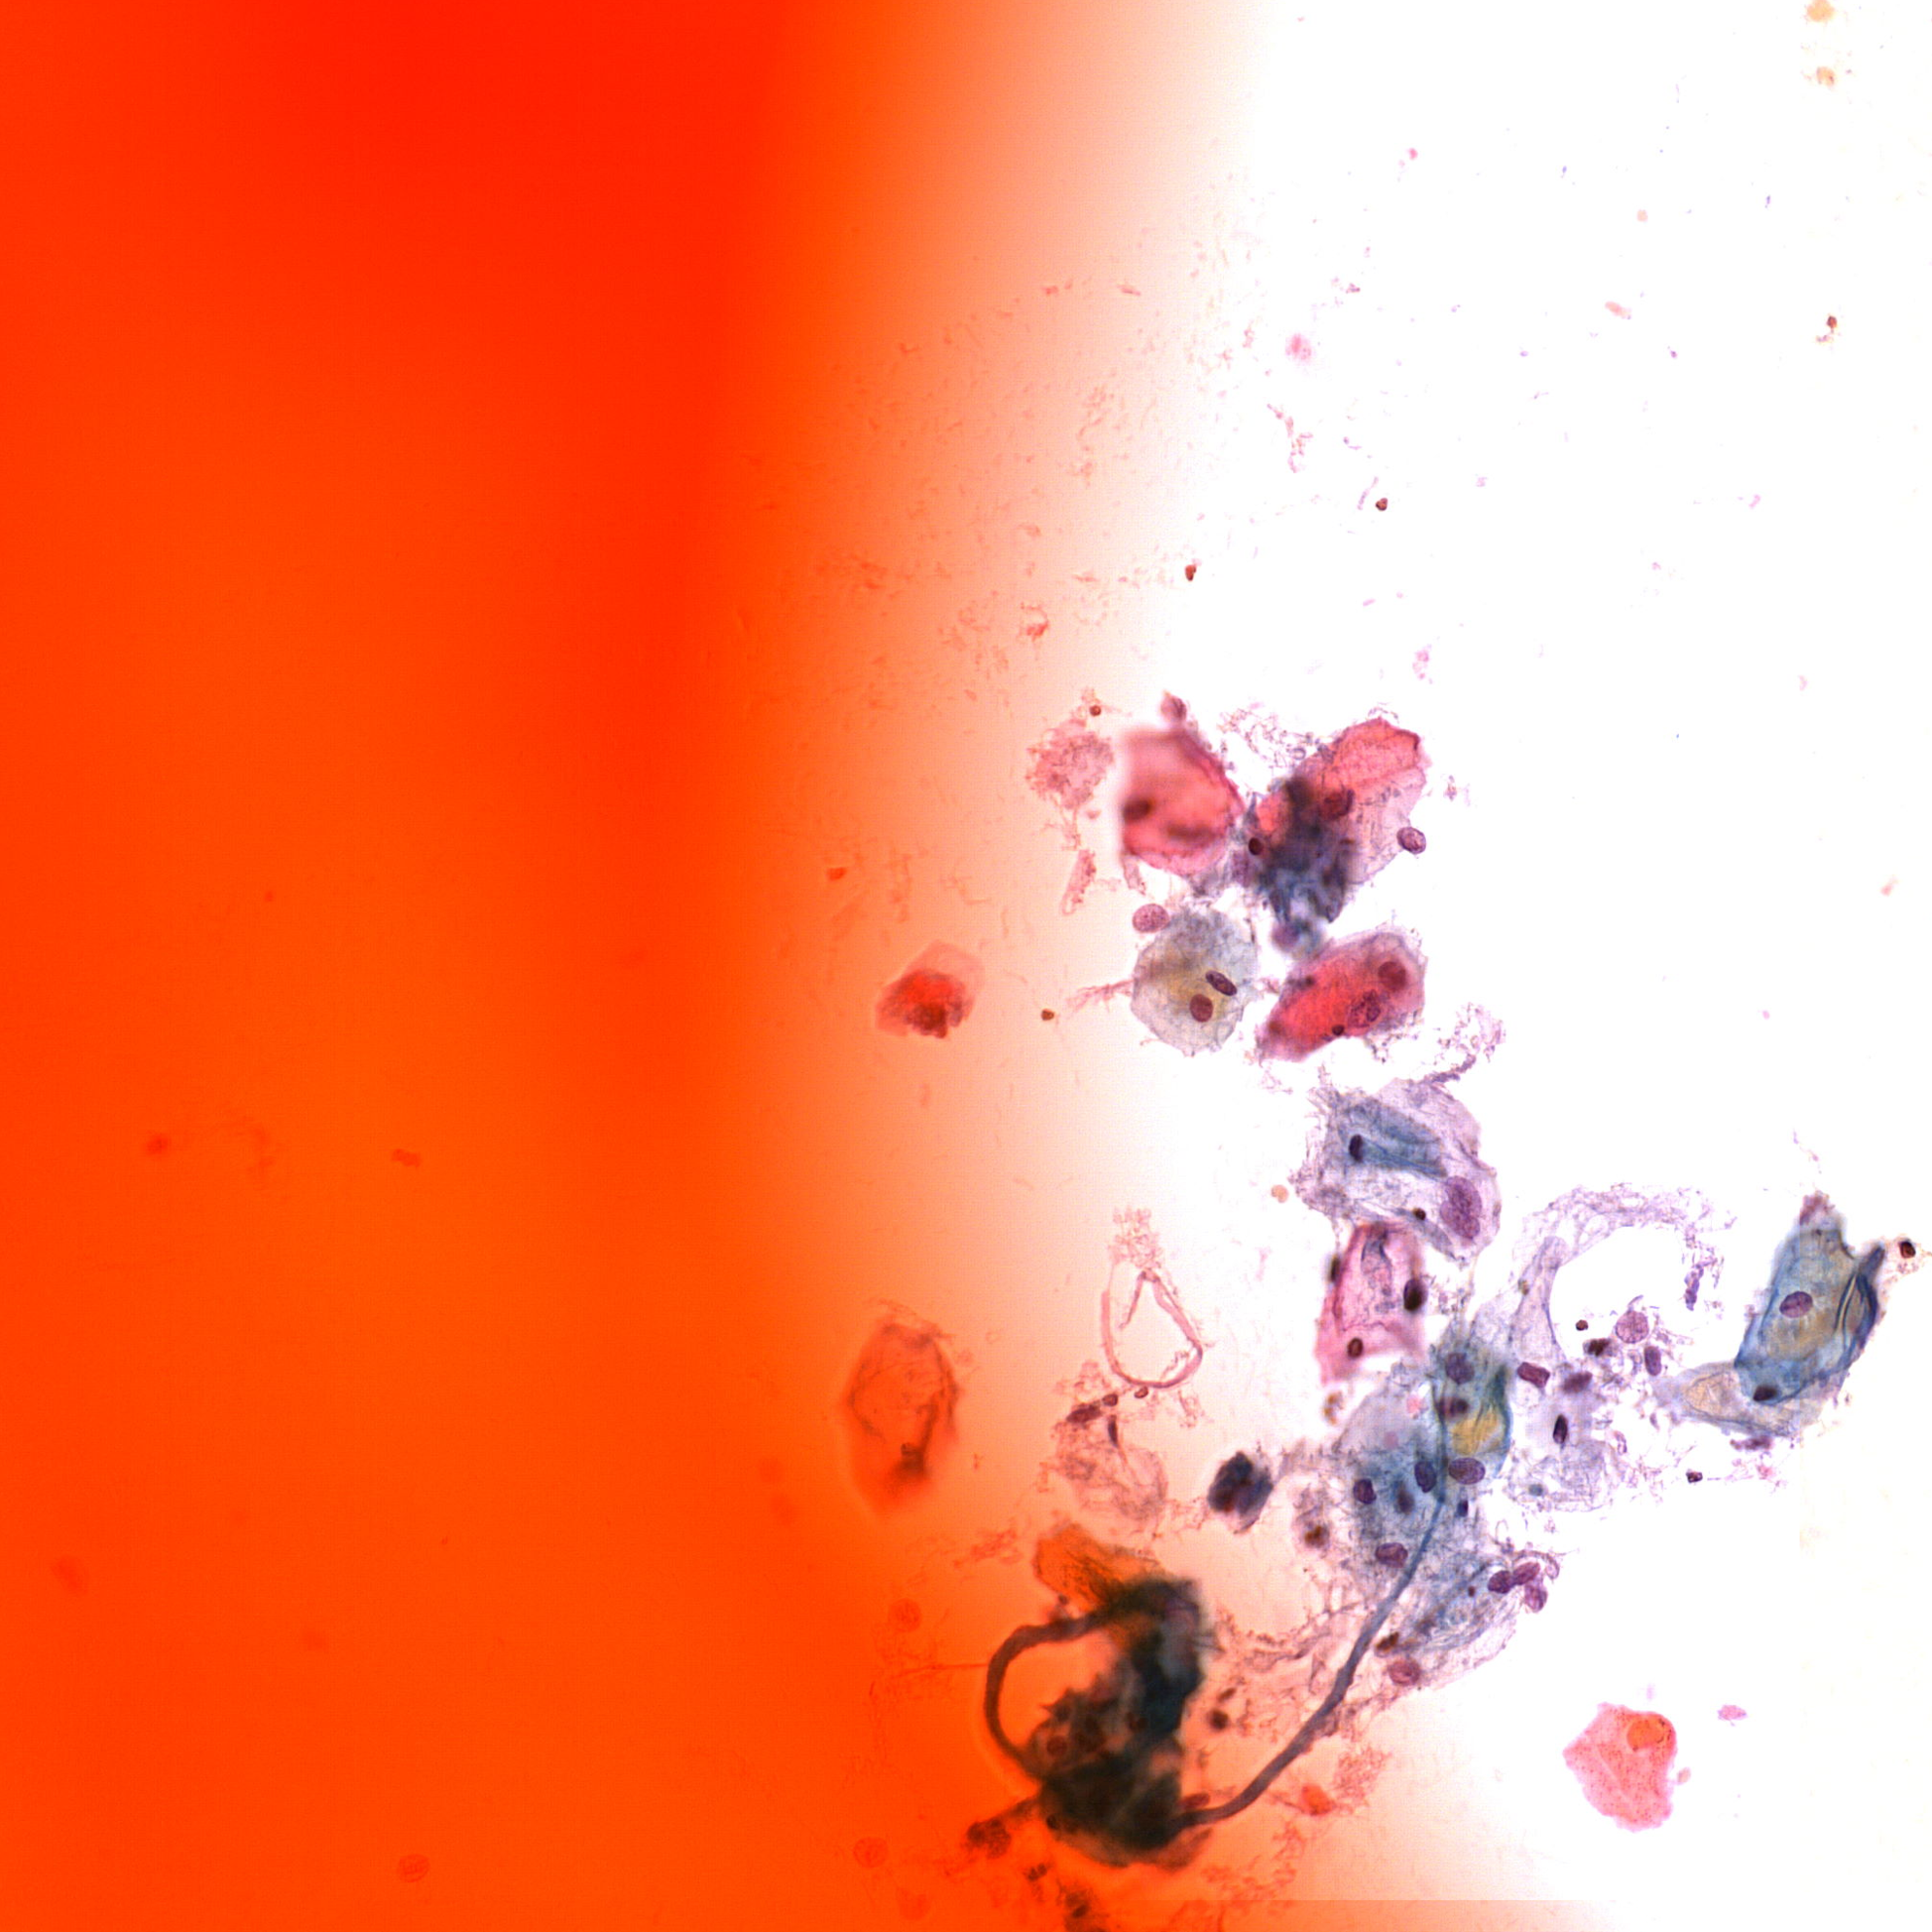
Papanicolaou-stained cervical smear.
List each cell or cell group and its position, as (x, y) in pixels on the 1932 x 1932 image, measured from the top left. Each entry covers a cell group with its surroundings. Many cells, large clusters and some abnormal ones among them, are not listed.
- (1333, 832): no epithelial abnormality (NILM)
- (1193, 978): no epithelial abnormality (NILM)
- (1352, 986): no epithelial abnormality (NILM)
- (1766, 1318): no epithelial abnormality (NILM)